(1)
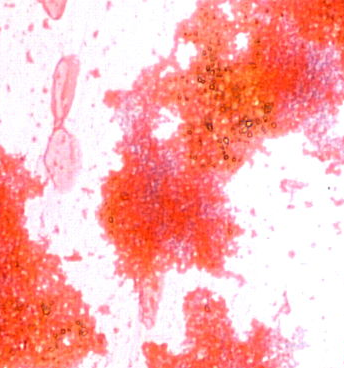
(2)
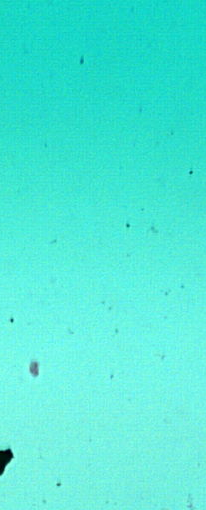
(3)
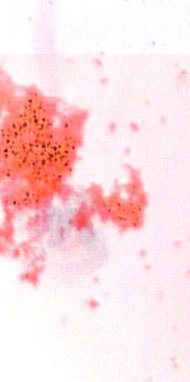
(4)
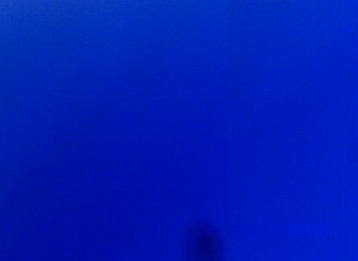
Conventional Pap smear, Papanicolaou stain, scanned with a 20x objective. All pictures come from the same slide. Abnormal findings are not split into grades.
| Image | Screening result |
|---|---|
| 1 | not interpretable |
| 2 | not interpretable |
| 3 | not interpretable |
| 4 | not interpretable |